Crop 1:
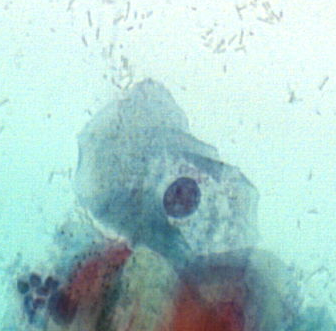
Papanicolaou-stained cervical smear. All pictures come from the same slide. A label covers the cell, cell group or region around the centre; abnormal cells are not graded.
Screening result: normal, NILM
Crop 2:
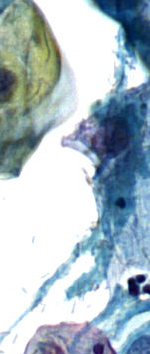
Screening result: not interpretable
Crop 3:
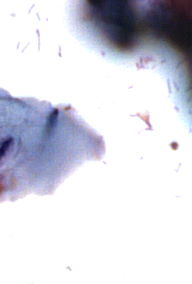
Screening result: not interpretable
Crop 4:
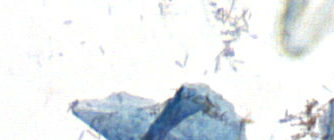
Screening result: not interpretable
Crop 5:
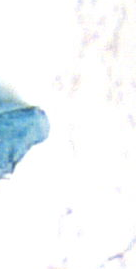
Screening result: not interpretable
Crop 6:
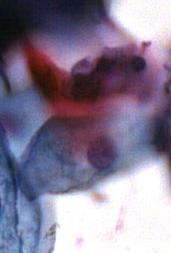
Screening result: not interpretable